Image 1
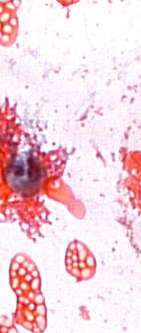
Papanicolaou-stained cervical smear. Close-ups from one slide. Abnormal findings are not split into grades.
Screening result: unsuitable for assessment
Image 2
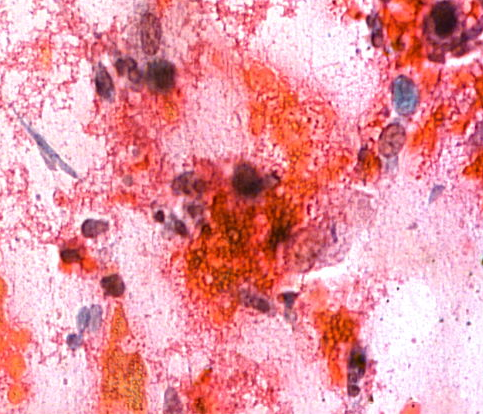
Screening result: unsuitable for assessment
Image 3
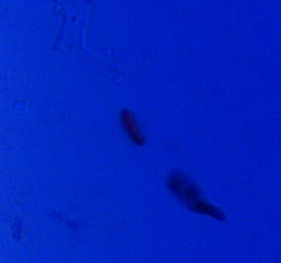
Screening result: unsuitable for assessment